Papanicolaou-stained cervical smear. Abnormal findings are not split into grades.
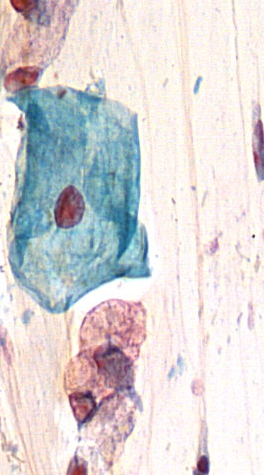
Read as normal, NILM.